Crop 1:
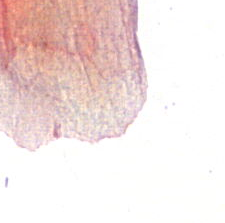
Cervical cytology (conventional smear), Papanicolaou stain.
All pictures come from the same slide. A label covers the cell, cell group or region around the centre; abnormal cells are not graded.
Not suitable for evaluation.
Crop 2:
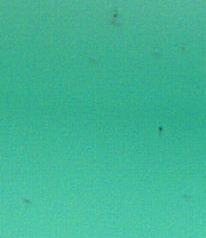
Classified as not suitable for evaluation.
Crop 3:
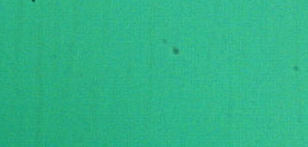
Not suitable for evaluation.
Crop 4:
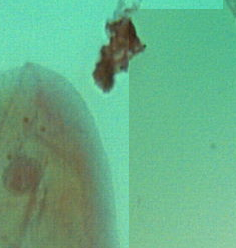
Seen here: not suitable for evaluation.
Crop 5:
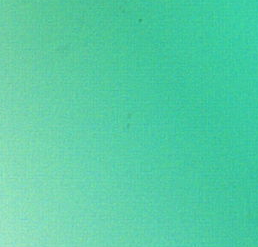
Read as not suitable for evaluation.